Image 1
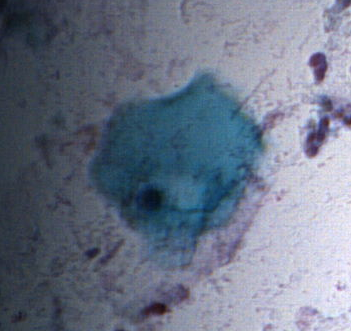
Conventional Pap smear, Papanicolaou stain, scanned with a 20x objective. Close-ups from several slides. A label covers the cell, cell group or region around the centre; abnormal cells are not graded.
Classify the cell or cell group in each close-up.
Seen here: unsuitable for assessment.
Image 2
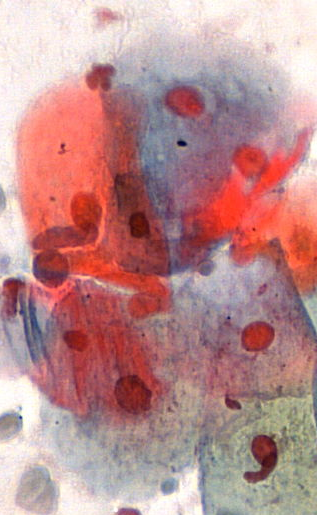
No epithelial abnormality (NILM).
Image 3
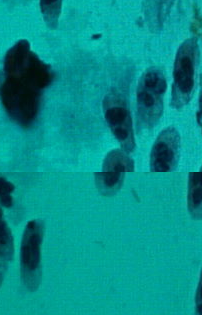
Read as unsuitable for assessment.
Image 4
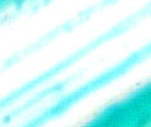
Unsuitable for assessment.
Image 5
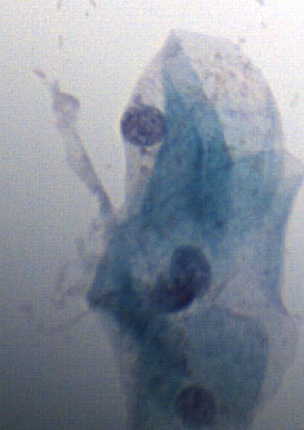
Interpretation: abnormal cells (epithelial cell abnormality).